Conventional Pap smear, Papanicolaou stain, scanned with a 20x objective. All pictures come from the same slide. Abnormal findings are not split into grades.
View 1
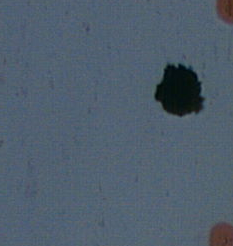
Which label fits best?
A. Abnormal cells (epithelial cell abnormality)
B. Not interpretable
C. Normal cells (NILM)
B. Not interpretable
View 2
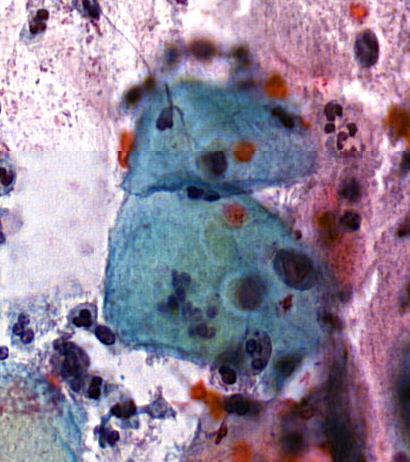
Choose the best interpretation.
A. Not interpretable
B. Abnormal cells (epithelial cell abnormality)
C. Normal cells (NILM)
A. Not interpretable